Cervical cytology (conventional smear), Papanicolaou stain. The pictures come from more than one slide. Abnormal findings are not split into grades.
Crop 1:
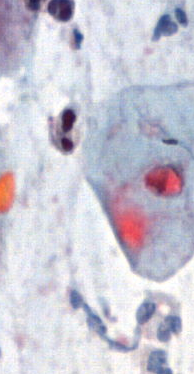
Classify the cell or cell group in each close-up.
Interpretation: unsuitable for assessment.
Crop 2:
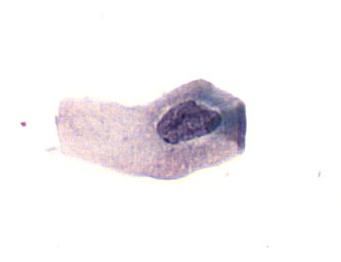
Epithelial cell abnormality.
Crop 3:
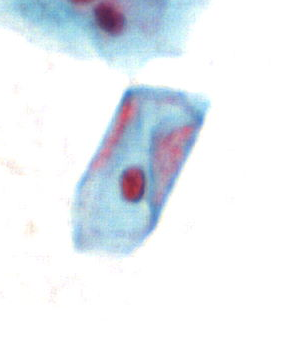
Seen here: no epithelial abnormality (NILM).
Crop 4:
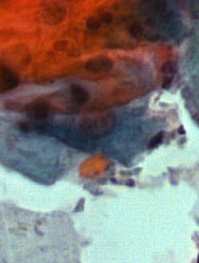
Unsuitable for assessment.
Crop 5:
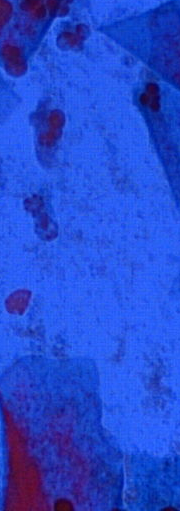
Unsuitable for assessment.
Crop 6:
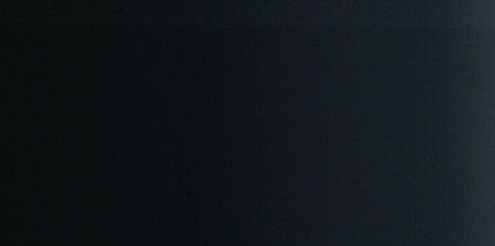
Classified as unsuitable for assessment.
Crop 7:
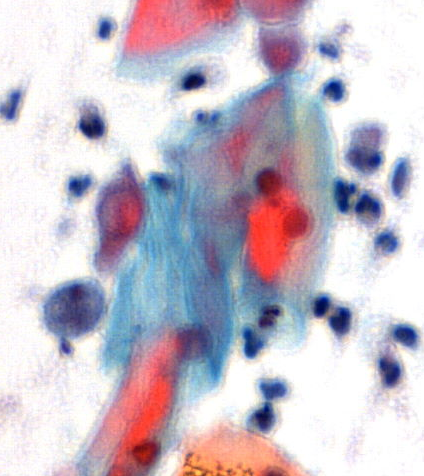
Read as unsuitable for assessment.
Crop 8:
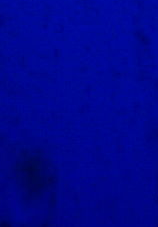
Classified as unsuitable for assessment.